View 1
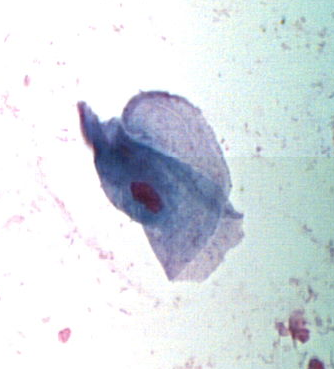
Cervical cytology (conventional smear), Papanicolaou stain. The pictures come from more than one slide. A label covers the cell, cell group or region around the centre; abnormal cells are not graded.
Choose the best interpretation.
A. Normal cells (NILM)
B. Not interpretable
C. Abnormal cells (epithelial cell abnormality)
A. Normal cells (NILM)
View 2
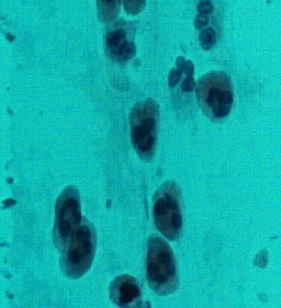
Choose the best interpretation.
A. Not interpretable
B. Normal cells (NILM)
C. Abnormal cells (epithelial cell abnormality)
A. Not interpretable
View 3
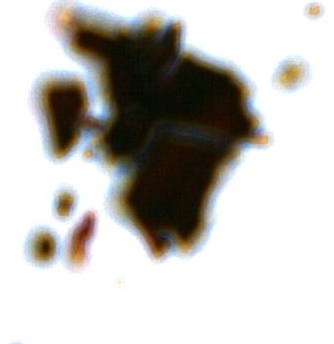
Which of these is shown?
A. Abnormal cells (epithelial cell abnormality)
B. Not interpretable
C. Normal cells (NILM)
B. Not interpretable